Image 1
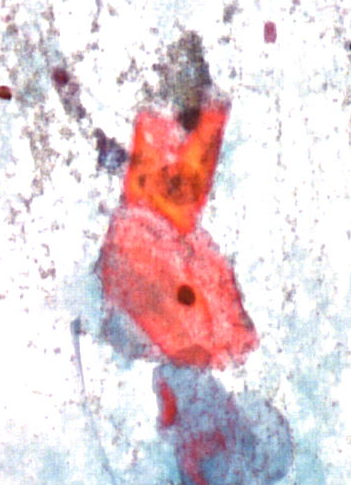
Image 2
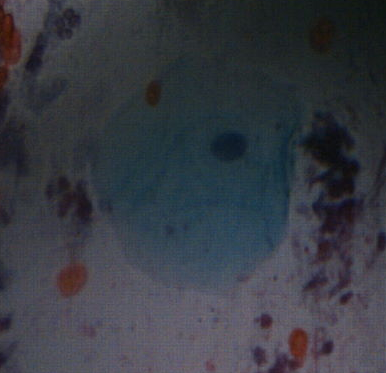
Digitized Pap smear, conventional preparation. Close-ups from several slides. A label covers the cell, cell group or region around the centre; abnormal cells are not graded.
Image 1: no epithelial abnormality (NILM)
Image 2: no epithelial abnormality (NILM)